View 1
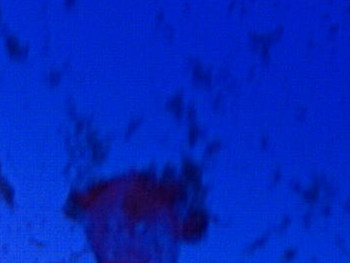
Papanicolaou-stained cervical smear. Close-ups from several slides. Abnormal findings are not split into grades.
Seen here: not interpretable.
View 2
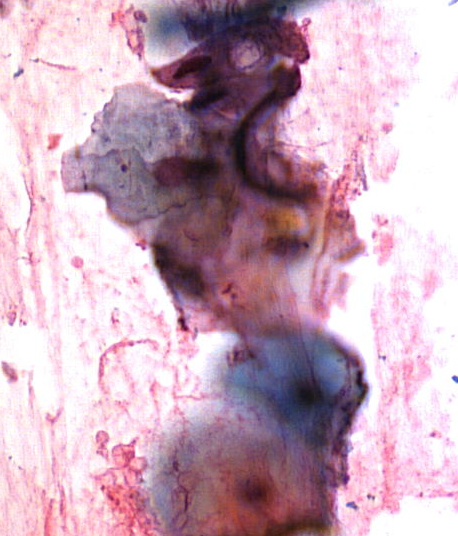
Read as not interpretable.
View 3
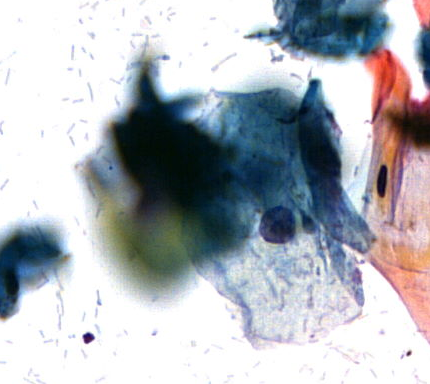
Interpretation: not interpretable.
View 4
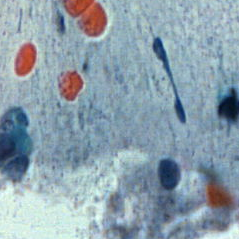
Seen here: not interpretable.
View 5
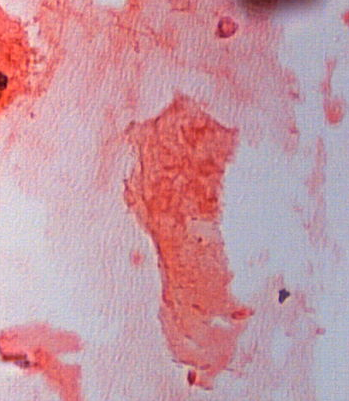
Read as not interpretable.